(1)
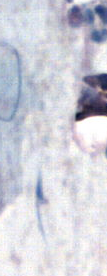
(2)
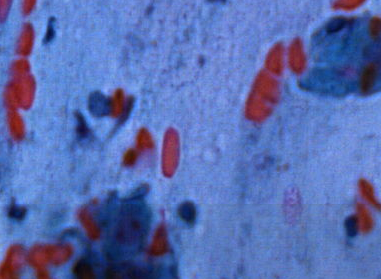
Cervical cytology (conventional smear), Papanicolaou stain.
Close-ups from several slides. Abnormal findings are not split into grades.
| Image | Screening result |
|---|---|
| 1 | not suitable for evaluation |
| 2 | not suitable for evaluation |